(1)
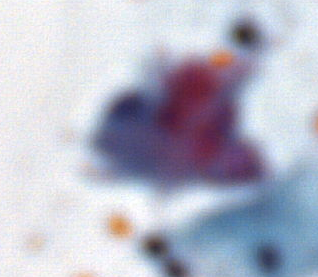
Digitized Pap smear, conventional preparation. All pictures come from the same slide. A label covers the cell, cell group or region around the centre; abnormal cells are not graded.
Seen here: unsuitable for assessment.
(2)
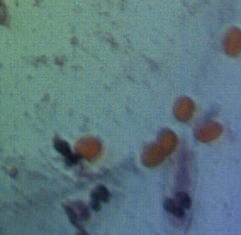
Interpretation: unsuitable for assessment.
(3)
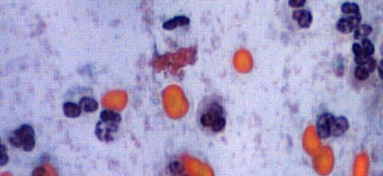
Interpretation: unsuitable for assessment.
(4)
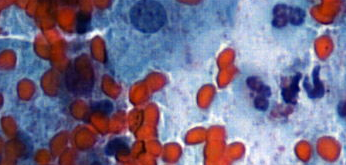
Classified as unsuitable for assessment.